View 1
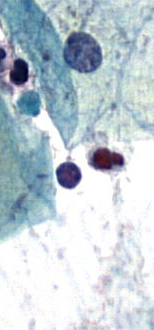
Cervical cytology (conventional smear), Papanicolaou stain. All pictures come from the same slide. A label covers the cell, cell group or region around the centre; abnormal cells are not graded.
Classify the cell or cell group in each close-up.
Seen here: negative for intraepithelial lesion or malignancy (NILM).
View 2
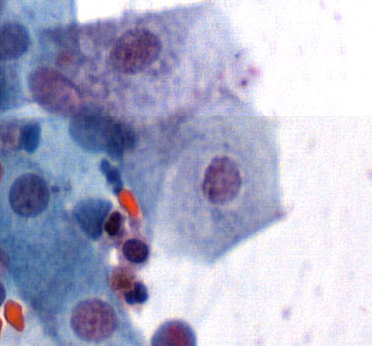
Interpretation: negative for intraepithelial lesion or malignancy (NILM).
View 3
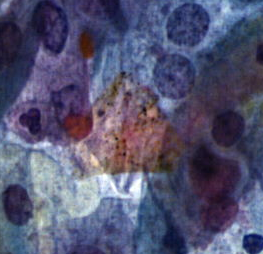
Seen here: abnormal epithelial cells.
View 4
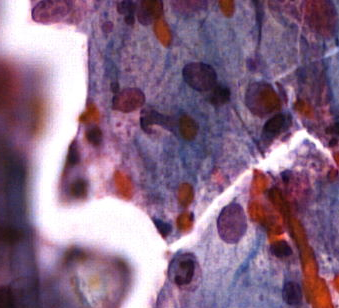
Seen here: negative for intraepithelial lesion or malignancy (NILM).